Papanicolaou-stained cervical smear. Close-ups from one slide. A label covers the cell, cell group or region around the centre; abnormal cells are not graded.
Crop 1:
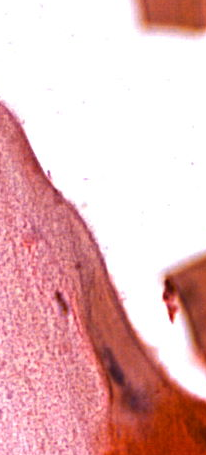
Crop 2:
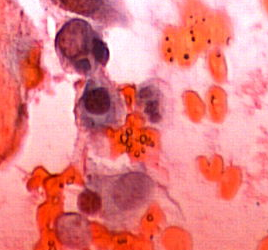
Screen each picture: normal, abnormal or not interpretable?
Crop 1: not suitable for evaluation
Crop 2: abnormal epithelial cells